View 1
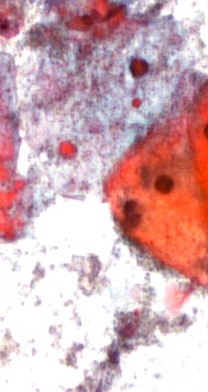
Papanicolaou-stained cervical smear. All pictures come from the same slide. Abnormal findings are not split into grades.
Seen here: not suitable for evaluation.
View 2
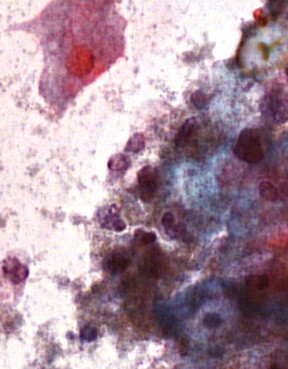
Read as not suitable for evaluation.
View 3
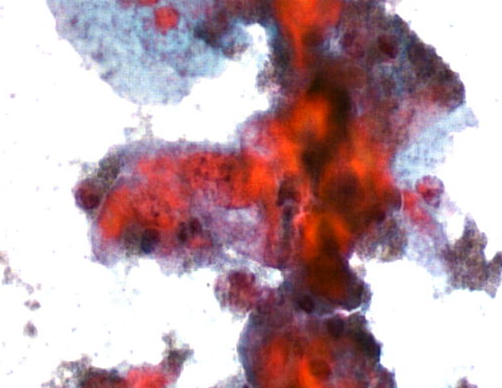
Read as not suitable for evaluation.
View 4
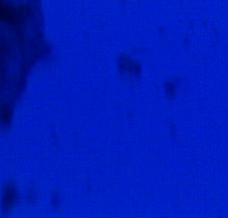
Classified as not suitable for evaluation.
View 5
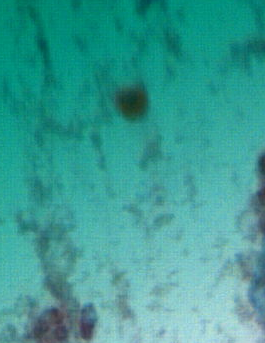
Not suitable for evaluation.
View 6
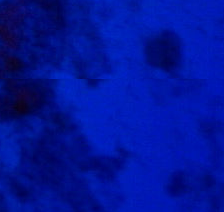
Not suitable for evaluation.